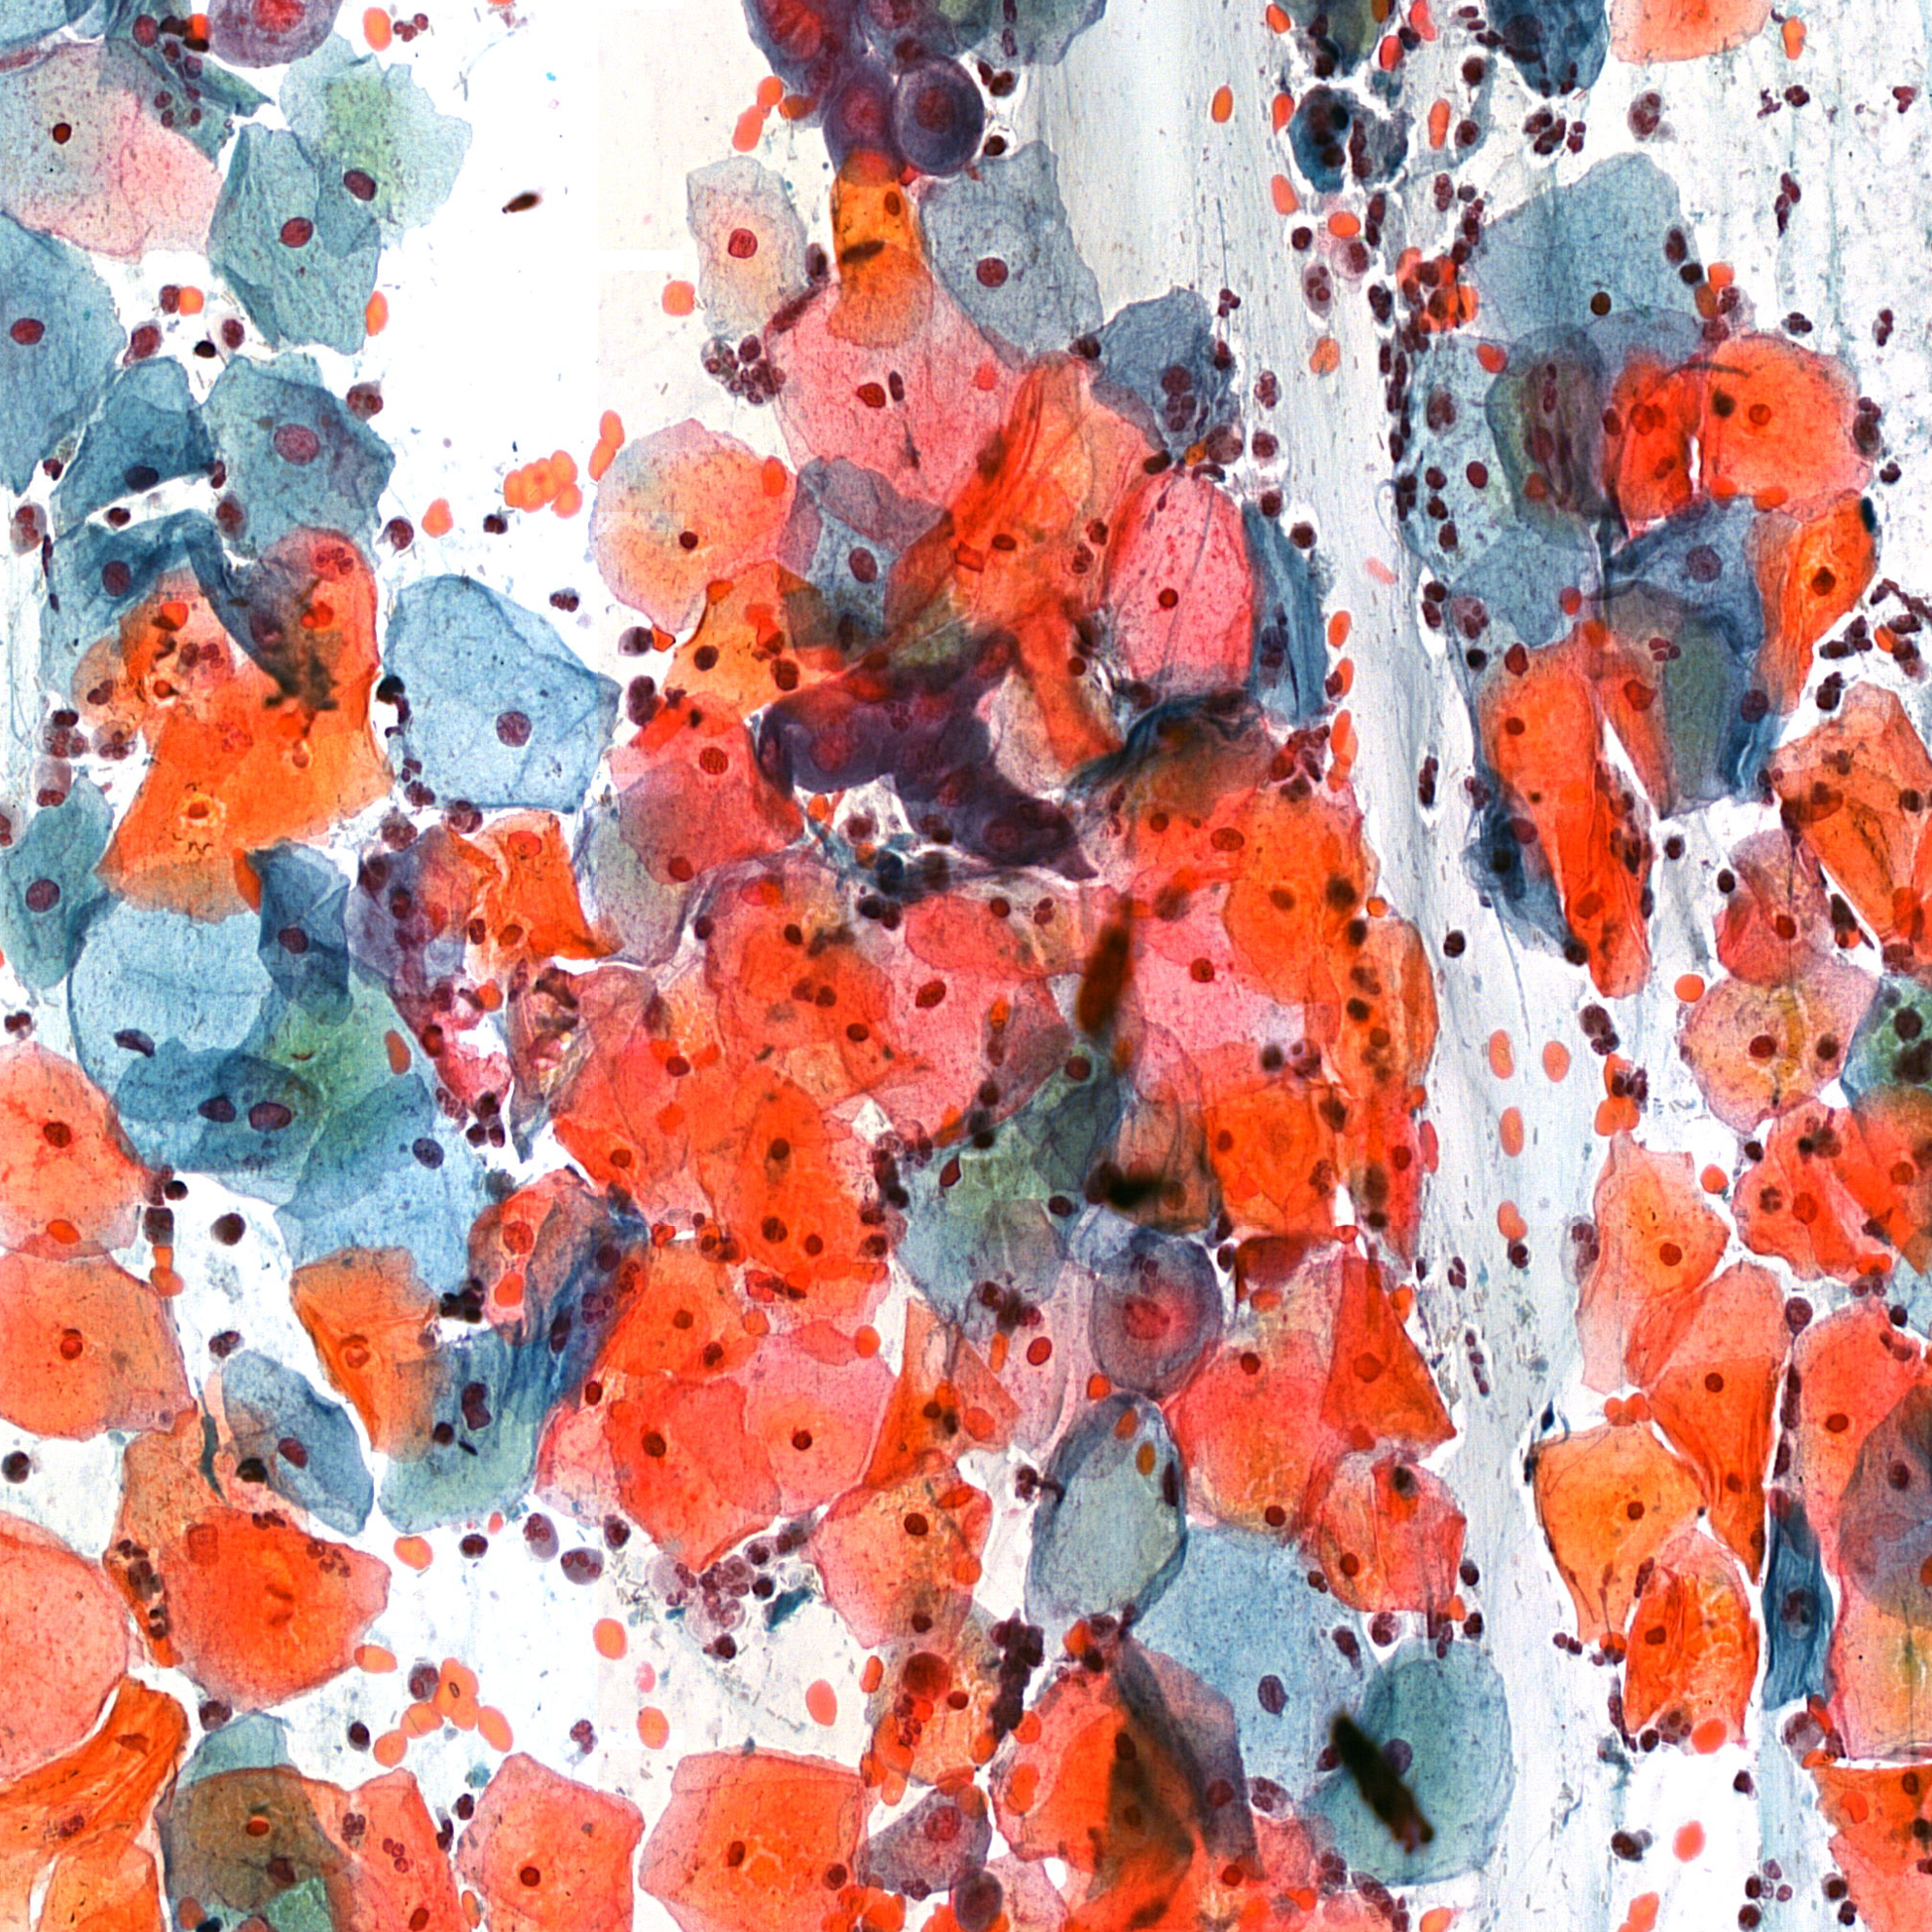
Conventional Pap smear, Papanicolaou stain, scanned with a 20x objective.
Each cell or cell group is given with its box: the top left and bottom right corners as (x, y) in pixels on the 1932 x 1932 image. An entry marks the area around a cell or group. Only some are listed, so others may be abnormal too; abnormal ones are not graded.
Normal, NILM: (118, 0), (558, 439); (111, 1264), (462, 1617)